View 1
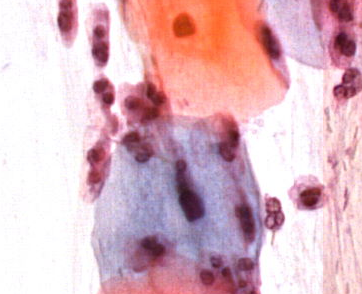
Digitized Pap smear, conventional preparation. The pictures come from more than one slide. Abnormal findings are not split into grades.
Screening result: not interpretable
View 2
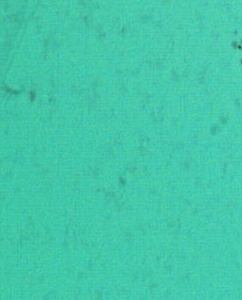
Screening result: not interpretable
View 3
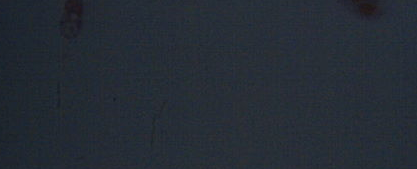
Screening result: not interpretable